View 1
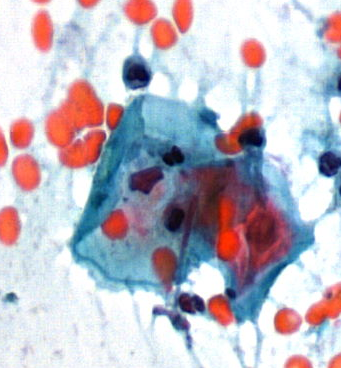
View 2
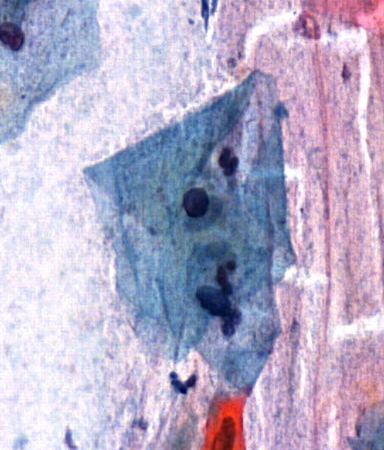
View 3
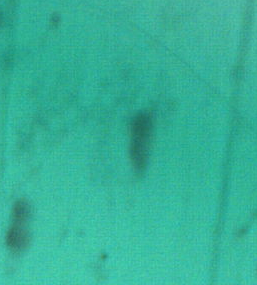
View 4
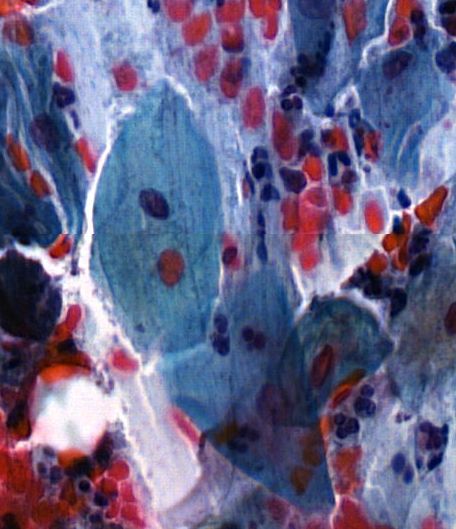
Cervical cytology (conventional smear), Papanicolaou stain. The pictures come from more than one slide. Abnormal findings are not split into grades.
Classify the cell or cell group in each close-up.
View 1: abnormal cells (epithelial cell abnormality)
View 2: no epithelial abnormality (NILM)
View 3: not interpretable
View 4: no epithelial abnormality (NILM)